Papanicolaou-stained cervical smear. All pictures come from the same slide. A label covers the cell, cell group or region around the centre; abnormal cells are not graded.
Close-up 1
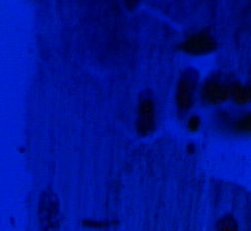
Read as not interpretable.
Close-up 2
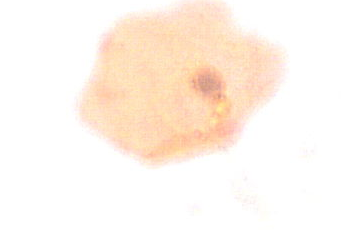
Read as not interpretable.
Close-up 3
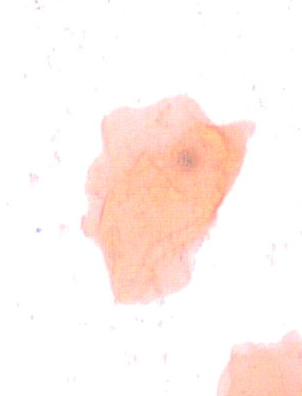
Interpretation: not interpretable.
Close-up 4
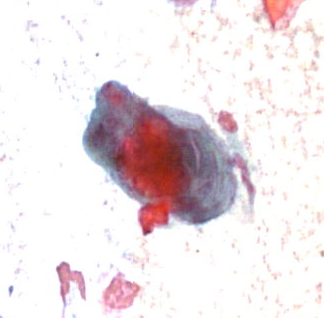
Abnormal cells (epithelial cell abnormality).
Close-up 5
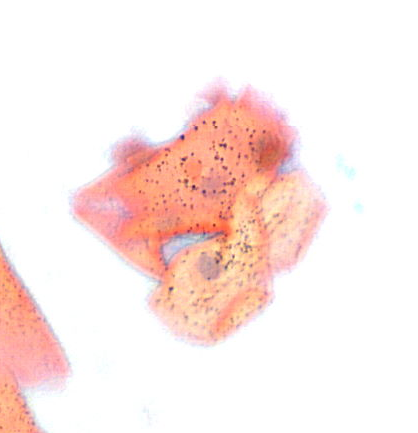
Interpretation: not interpretable.
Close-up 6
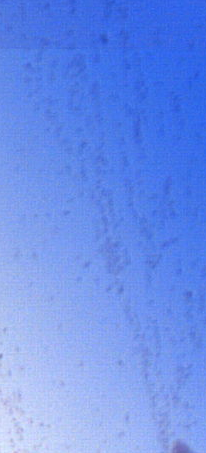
Seen here: not interpretable.